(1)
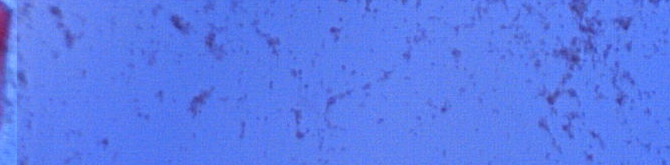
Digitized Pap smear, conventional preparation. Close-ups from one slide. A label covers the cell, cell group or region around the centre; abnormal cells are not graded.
Interpretation: not suitable for evaluation.
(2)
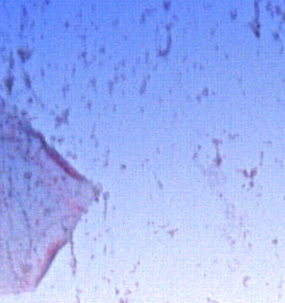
Not suitable for evaluation.
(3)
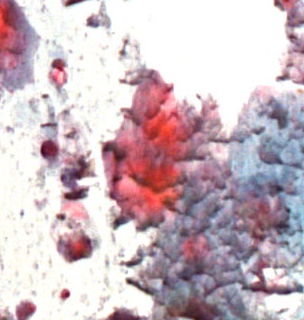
Classified as not suitable for evaluation.
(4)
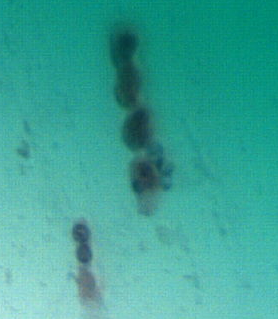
Not suitable for evaluation.